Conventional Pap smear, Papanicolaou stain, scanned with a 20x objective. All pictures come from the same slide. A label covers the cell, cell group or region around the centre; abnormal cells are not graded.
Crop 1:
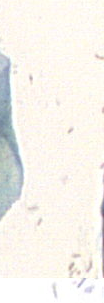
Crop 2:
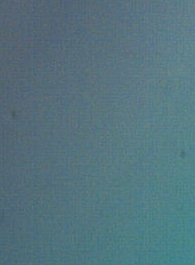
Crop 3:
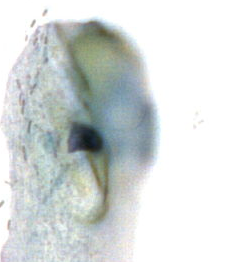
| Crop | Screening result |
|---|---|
| 1 | not suitable for evaluation |
| 2 | not suitable for evaluation |
| 3 | not suitable for evaluation |